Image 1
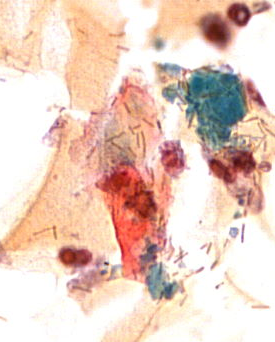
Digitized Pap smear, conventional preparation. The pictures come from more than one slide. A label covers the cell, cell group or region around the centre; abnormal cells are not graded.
Seen here: unsuitable for assessment.
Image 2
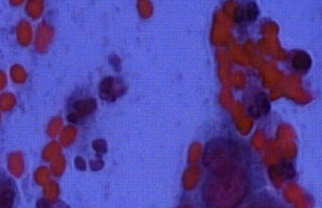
Unsuitable for assessment.
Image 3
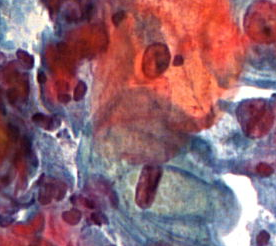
Seen here: no epithelial abnormality (NILM).
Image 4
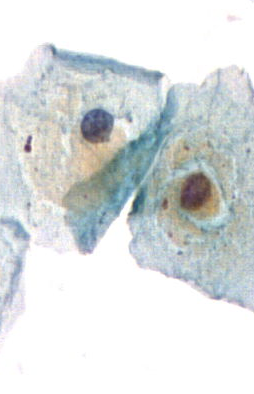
No epithelial abnormality (NILM).
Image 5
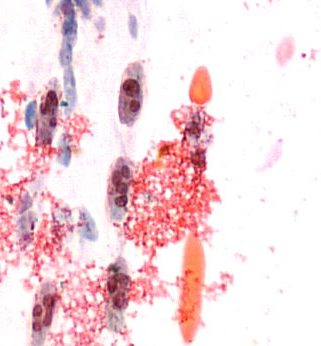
Interpretation: unsuitable for assessment.
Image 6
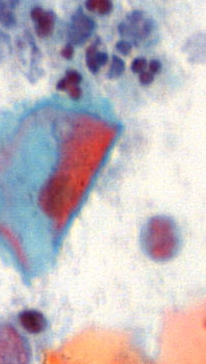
Read as unsuitable for assessment.